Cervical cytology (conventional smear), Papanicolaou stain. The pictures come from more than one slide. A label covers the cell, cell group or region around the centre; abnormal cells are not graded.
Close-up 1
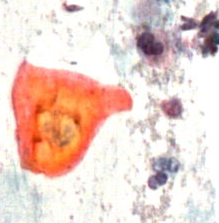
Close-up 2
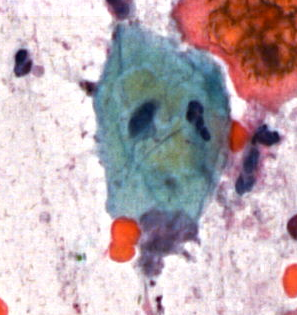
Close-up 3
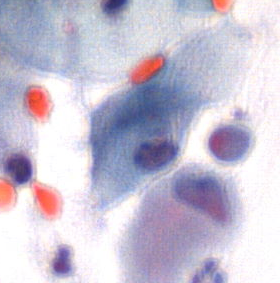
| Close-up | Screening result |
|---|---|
| 1 | not interpretable |
| 2 | no epithelial abnormality (NILM) |
| 3 | epithelial cell abnormality |